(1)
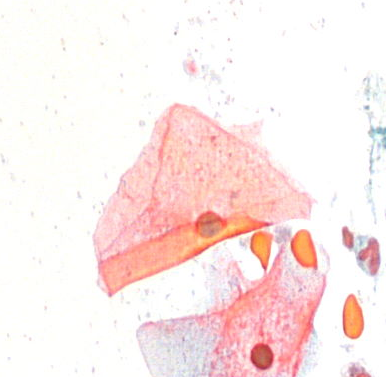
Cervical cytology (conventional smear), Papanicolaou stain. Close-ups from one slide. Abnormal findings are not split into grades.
{"screening_result": "normal cells (NILM)"}
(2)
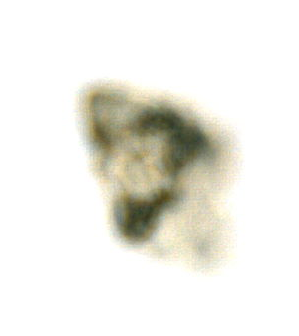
{"screening_result": "not interpretable"}
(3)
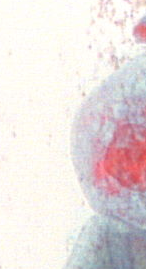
{"screening_result": "abnormal cells (epithelial cell abnormality)"}